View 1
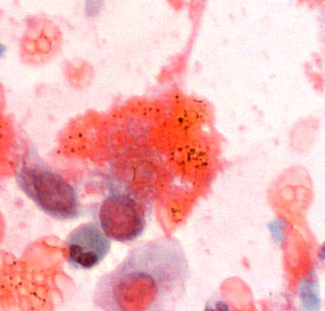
Papanicolaou-stained cervical smear.
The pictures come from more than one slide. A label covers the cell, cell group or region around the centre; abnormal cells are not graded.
Interpretation: unsuitable for assessment.
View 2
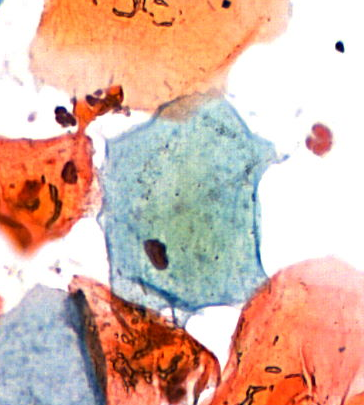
Interpretation: negative for intraepithelial lesion or malignancy (NILM).
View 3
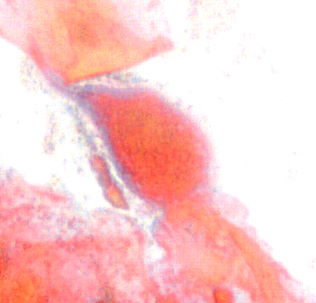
Interpretation: unsuitable for assessment.
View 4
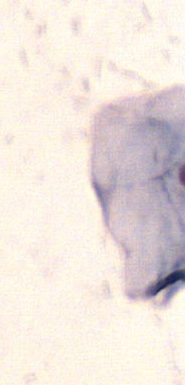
Unsuitable for assessment.